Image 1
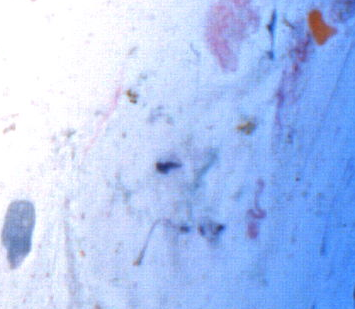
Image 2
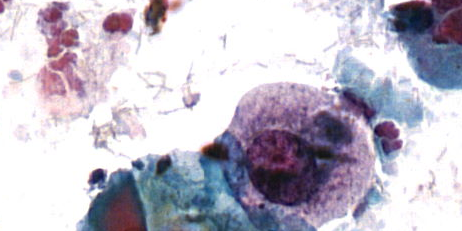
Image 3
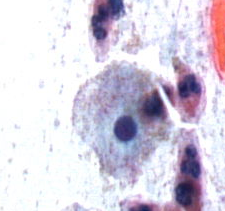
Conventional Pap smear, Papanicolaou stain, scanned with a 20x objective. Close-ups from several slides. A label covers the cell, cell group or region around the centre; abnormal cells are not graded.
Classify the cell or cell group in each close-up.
Image 1: not suitable for evaluation
Image 2: abnormal cells (epithelial cell abnormality)
Image 3: negative for intraepithelial lesion or malignancy (NILM)